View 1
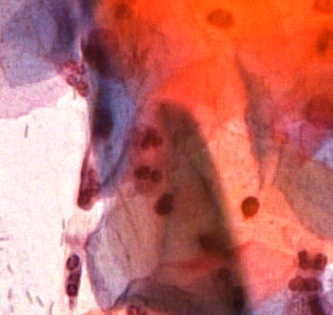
Conventional Pap smear, Papanicolaou stain, scanned with a 20x objective.
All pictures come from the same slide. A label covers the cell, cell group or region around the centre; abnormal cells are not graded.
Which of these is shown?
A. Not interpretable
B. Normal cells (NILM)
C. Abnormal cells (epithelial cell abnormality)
A. Not interpretable
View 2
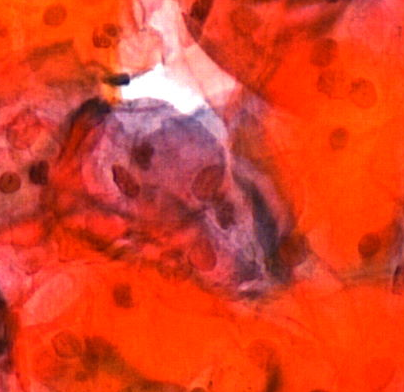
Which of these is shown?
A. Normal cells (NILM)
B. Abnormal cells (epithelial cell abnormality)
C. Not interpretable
C. Not interpretable
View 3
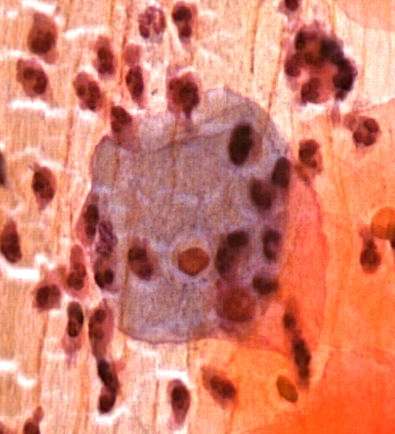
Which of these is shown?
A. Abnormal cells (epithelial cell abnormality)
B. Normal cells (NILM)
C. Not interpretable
B. Normal cells (NILM)